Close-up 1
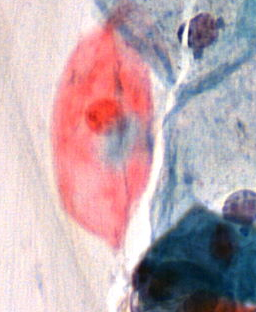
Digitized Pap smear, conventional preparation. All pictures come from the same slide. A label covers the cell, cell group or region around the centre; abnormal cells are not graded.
Seen here: normal cells (NILM).
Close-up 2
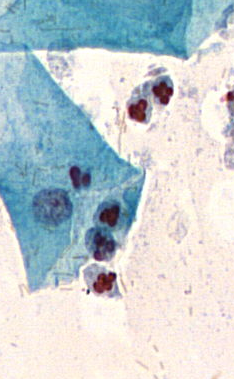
Read as normal cells (NILM).
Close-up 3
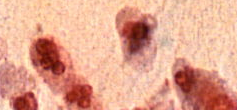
Interpretation: abnormal cells (epithelial cell abnormality).